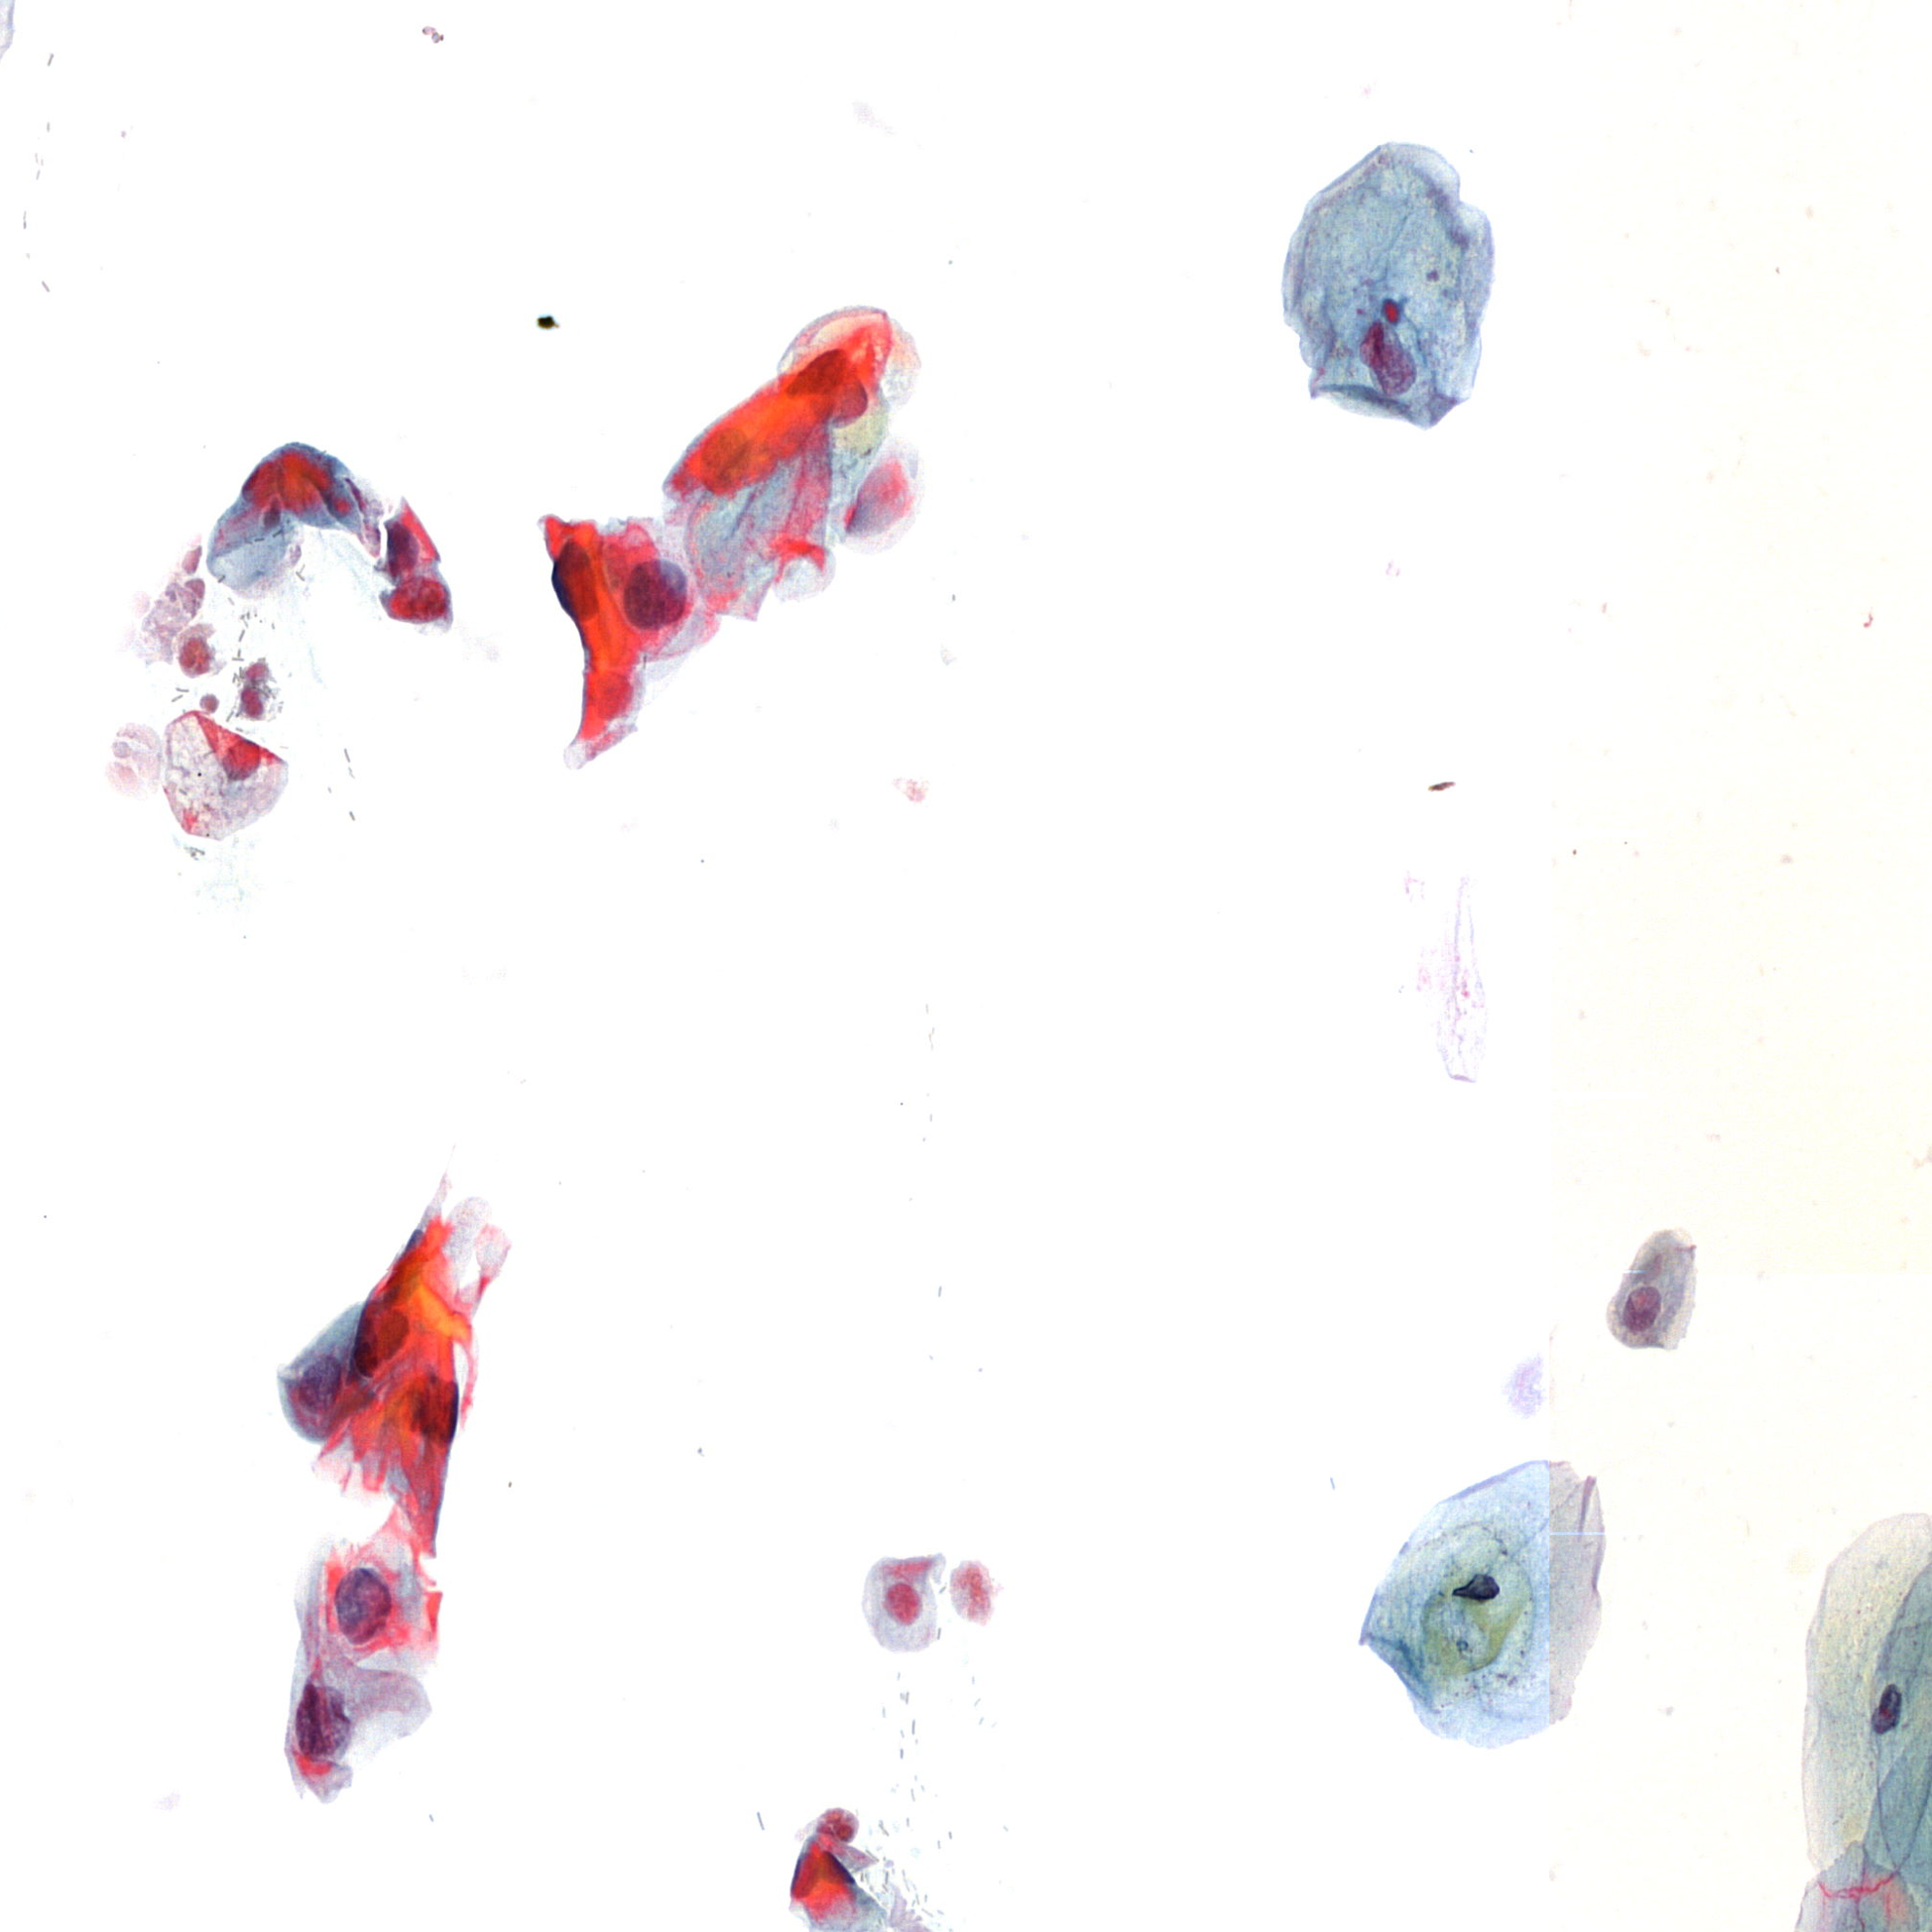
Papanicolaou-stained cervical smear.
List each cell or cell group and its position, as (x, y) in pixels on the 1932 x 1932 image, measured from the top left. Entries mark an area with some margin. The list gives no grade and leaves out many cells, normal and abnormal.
- (618, 616): epithelial cell abnormality
- (395, 1387): epithelial cell abnormality
- (1465, 1610): normal cells (NILM)
- (413, 1627): epithelial cell abnormality
- (1904, 1818): normal cells (NILM)